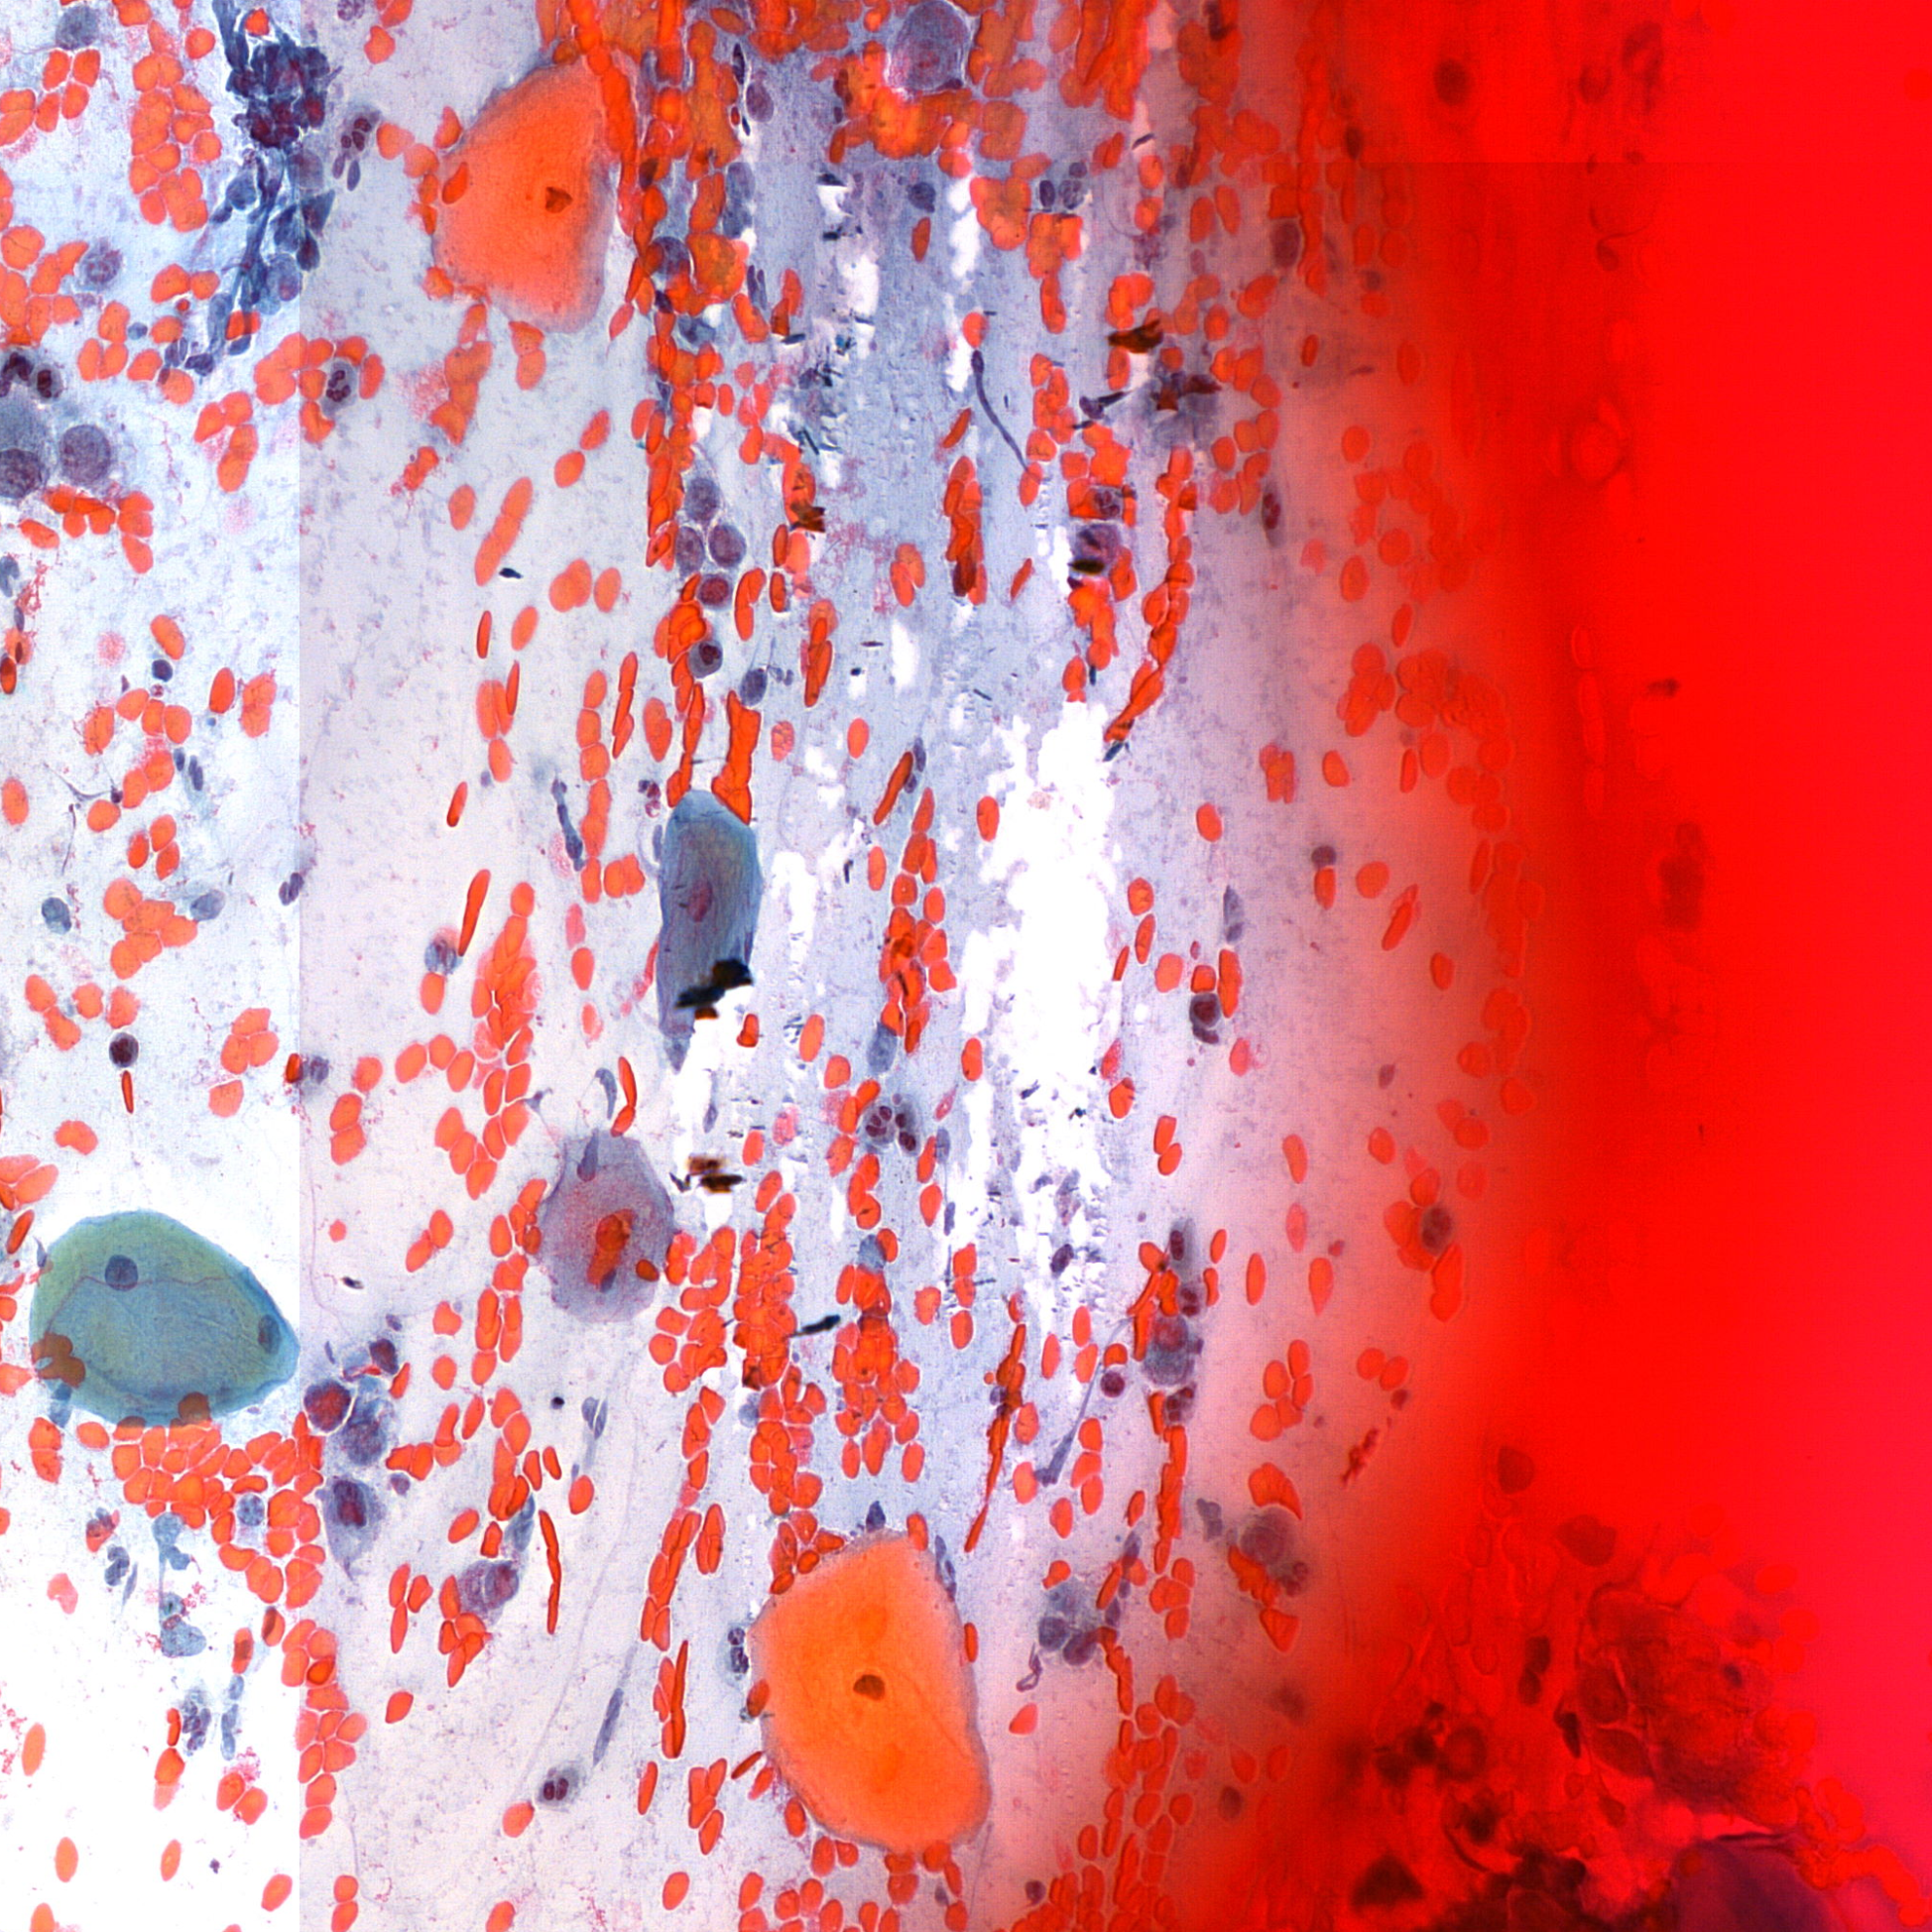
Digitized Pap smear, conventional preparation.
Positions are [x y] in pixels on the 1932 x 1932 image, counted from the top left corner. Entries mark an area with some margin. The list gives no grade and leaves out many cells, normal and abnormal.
- [909 112]: epithelial cell abnormality
- [35 292]: epithelial cell abnormality
- [680 445]: epithelial cell abnormality
- [710 865]: normal cells (NILM)
- [214 1391]: normal cells (NILM)